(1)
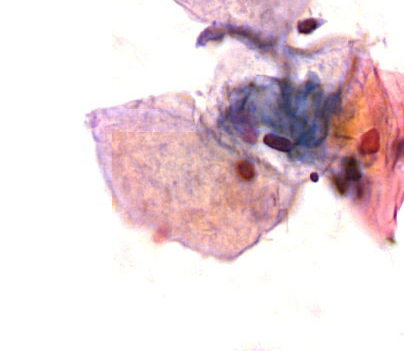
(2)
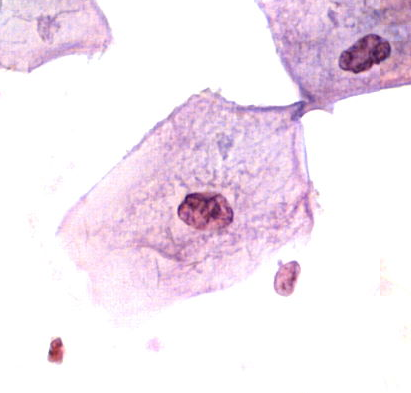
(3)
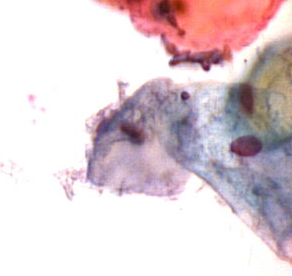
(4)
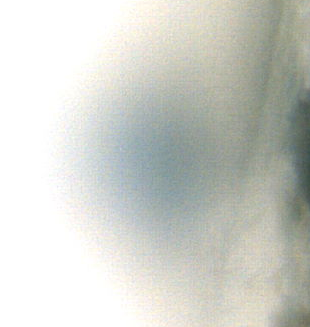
Digitized Pap smear, conventional preparation.
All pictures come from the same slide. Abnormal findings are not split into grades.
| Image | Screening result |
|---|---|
| 1 | normal cells (NILM) |
| 2 | epithelial cell abnormality |
| 3 | normal cells (NILM) |
| 4 | not suitable for evaluation |